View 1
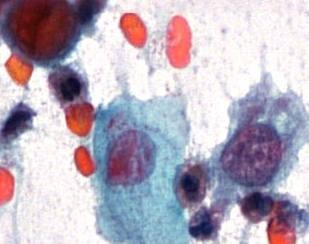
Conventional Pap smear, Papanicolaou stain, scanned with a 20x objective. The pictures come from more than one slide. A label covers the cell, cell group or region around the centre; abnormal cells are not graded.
{"screening_result": "abnormal cells (epithelial cell abnormality)"}
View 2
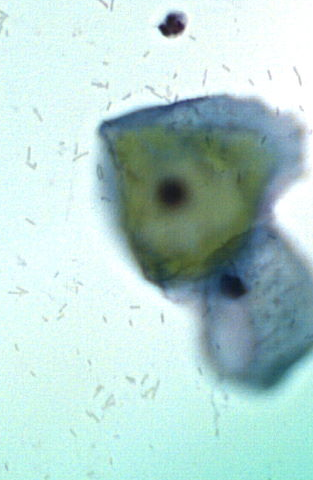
{"screening_result": "not interpretable"}
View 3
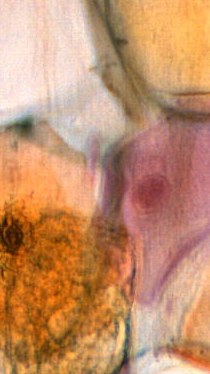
{"screening_result": "not interpretable"}
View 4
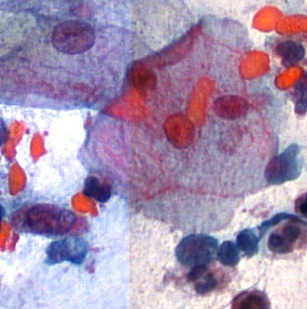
{"screening_result": "normal cells (NILM)"}
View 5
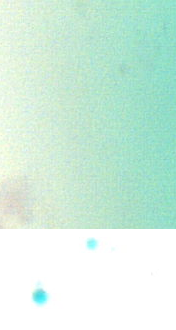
{"screening_result": "not interpretable"}